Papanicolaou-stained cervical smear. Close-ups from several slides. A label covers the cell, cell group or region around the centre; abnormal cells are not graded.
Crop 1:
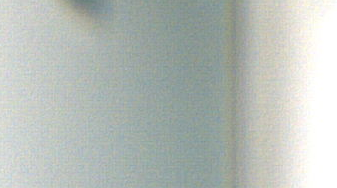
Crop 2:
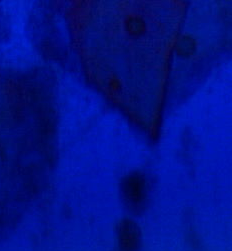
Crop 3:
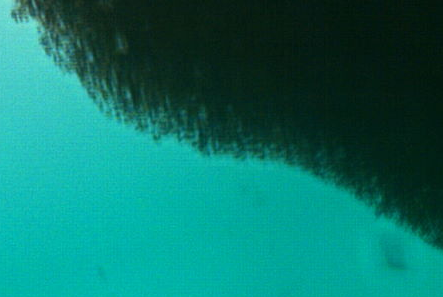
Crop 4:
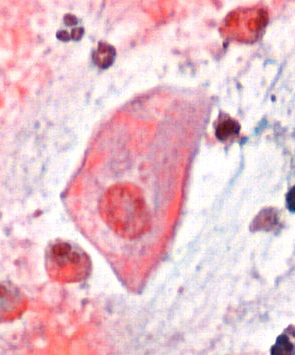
Crop 1: unsuitable for assessment
Crop 2: unsuitable for assessment
Crop 3: unsuitable for assessment
Crop 4: abnormal epithelial cells